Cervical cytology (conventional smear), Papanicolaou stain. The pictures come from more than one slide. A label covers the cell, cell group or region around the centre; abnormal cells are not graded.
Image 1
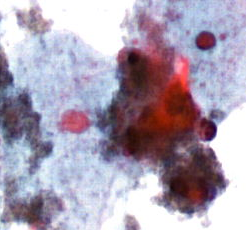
Classified as unsuitable for assessment.
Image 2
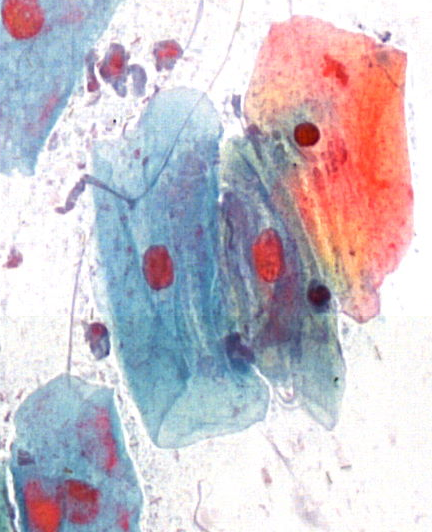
Classified as normal, NILM.
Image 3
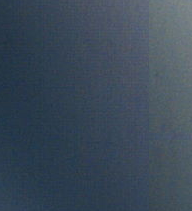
Unsuitable for assessment.
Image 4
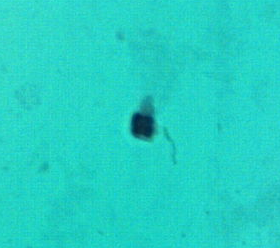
Classified as unsuitable for assessment.
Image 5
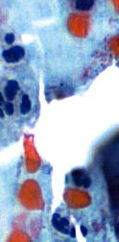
Interpretation: unsuitable for assessment.